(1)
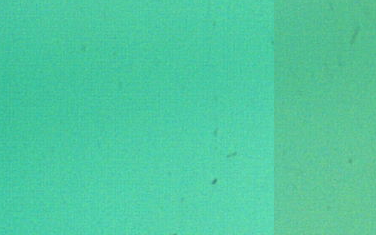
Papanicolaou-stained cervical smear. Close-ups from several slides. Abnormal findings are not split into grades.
Not suitable for evaluation.
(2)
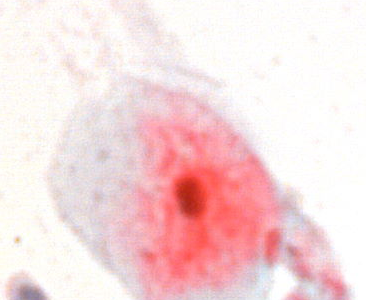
Seen here: negative for intraepithelial lesion or malignancy (NILM).
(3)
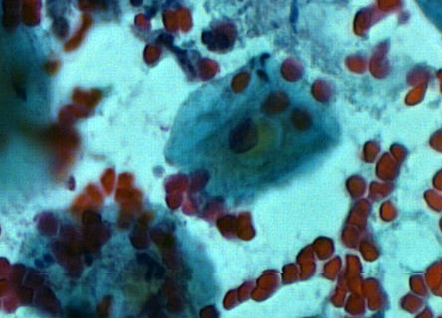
Interpretation: negative for intraepithelial lesion or malignancy (NILM).
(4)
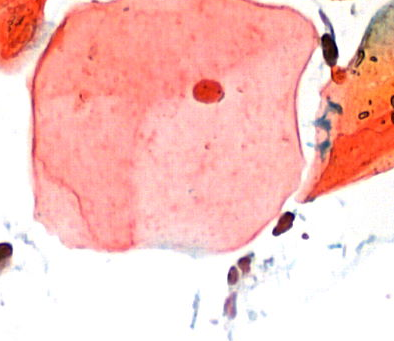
Seen here: negative for intraepithelial lesion or malignancy (NILM).
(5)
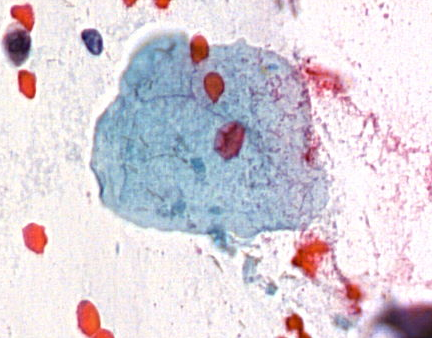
Interpretation: negative for intraepithelial lesion or malignancy (NILM).
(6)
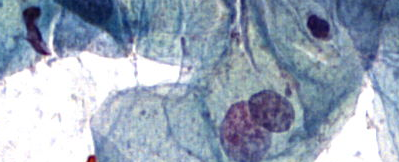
Classified as epithelial cell abnormality.